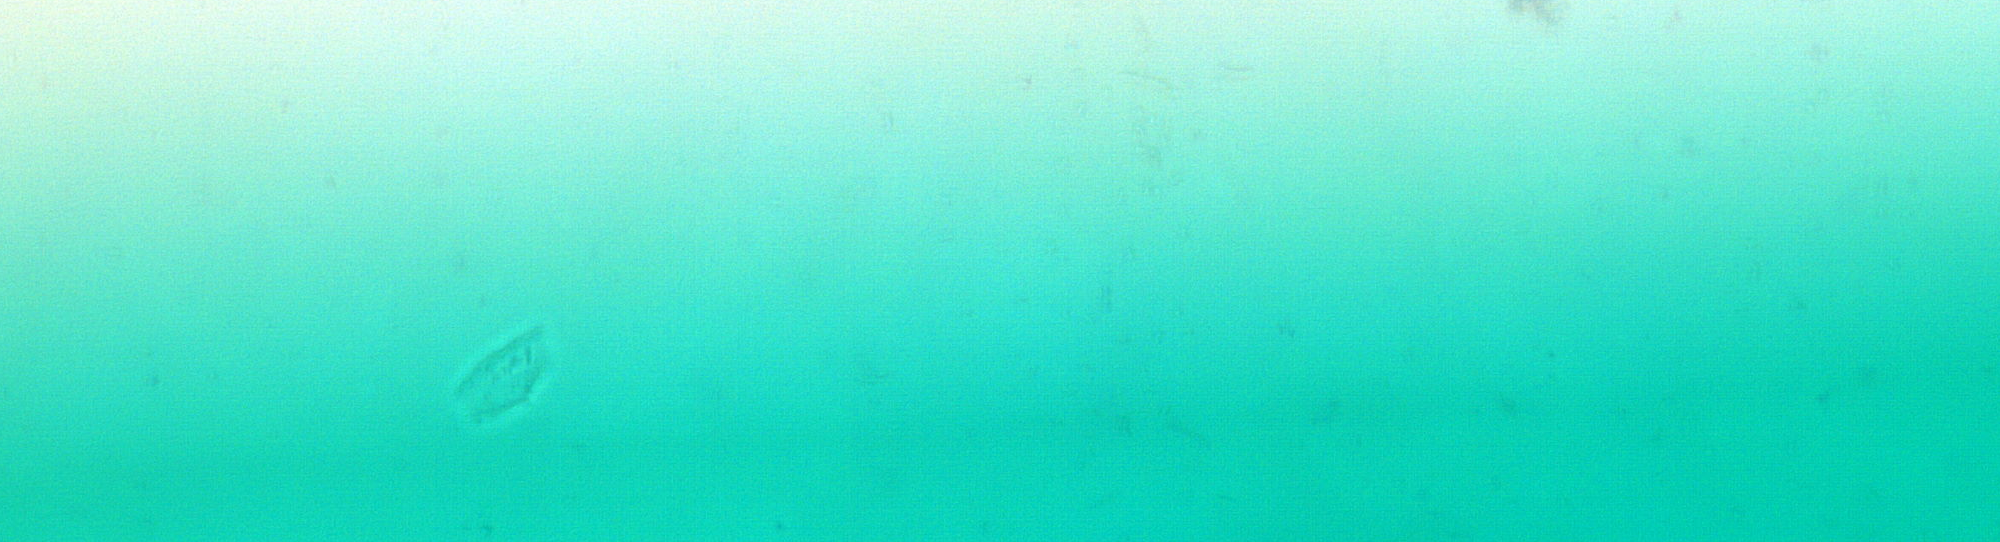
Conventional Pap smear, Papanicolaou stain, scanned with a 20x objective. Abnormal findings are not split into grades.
Not suitable for evaluation.